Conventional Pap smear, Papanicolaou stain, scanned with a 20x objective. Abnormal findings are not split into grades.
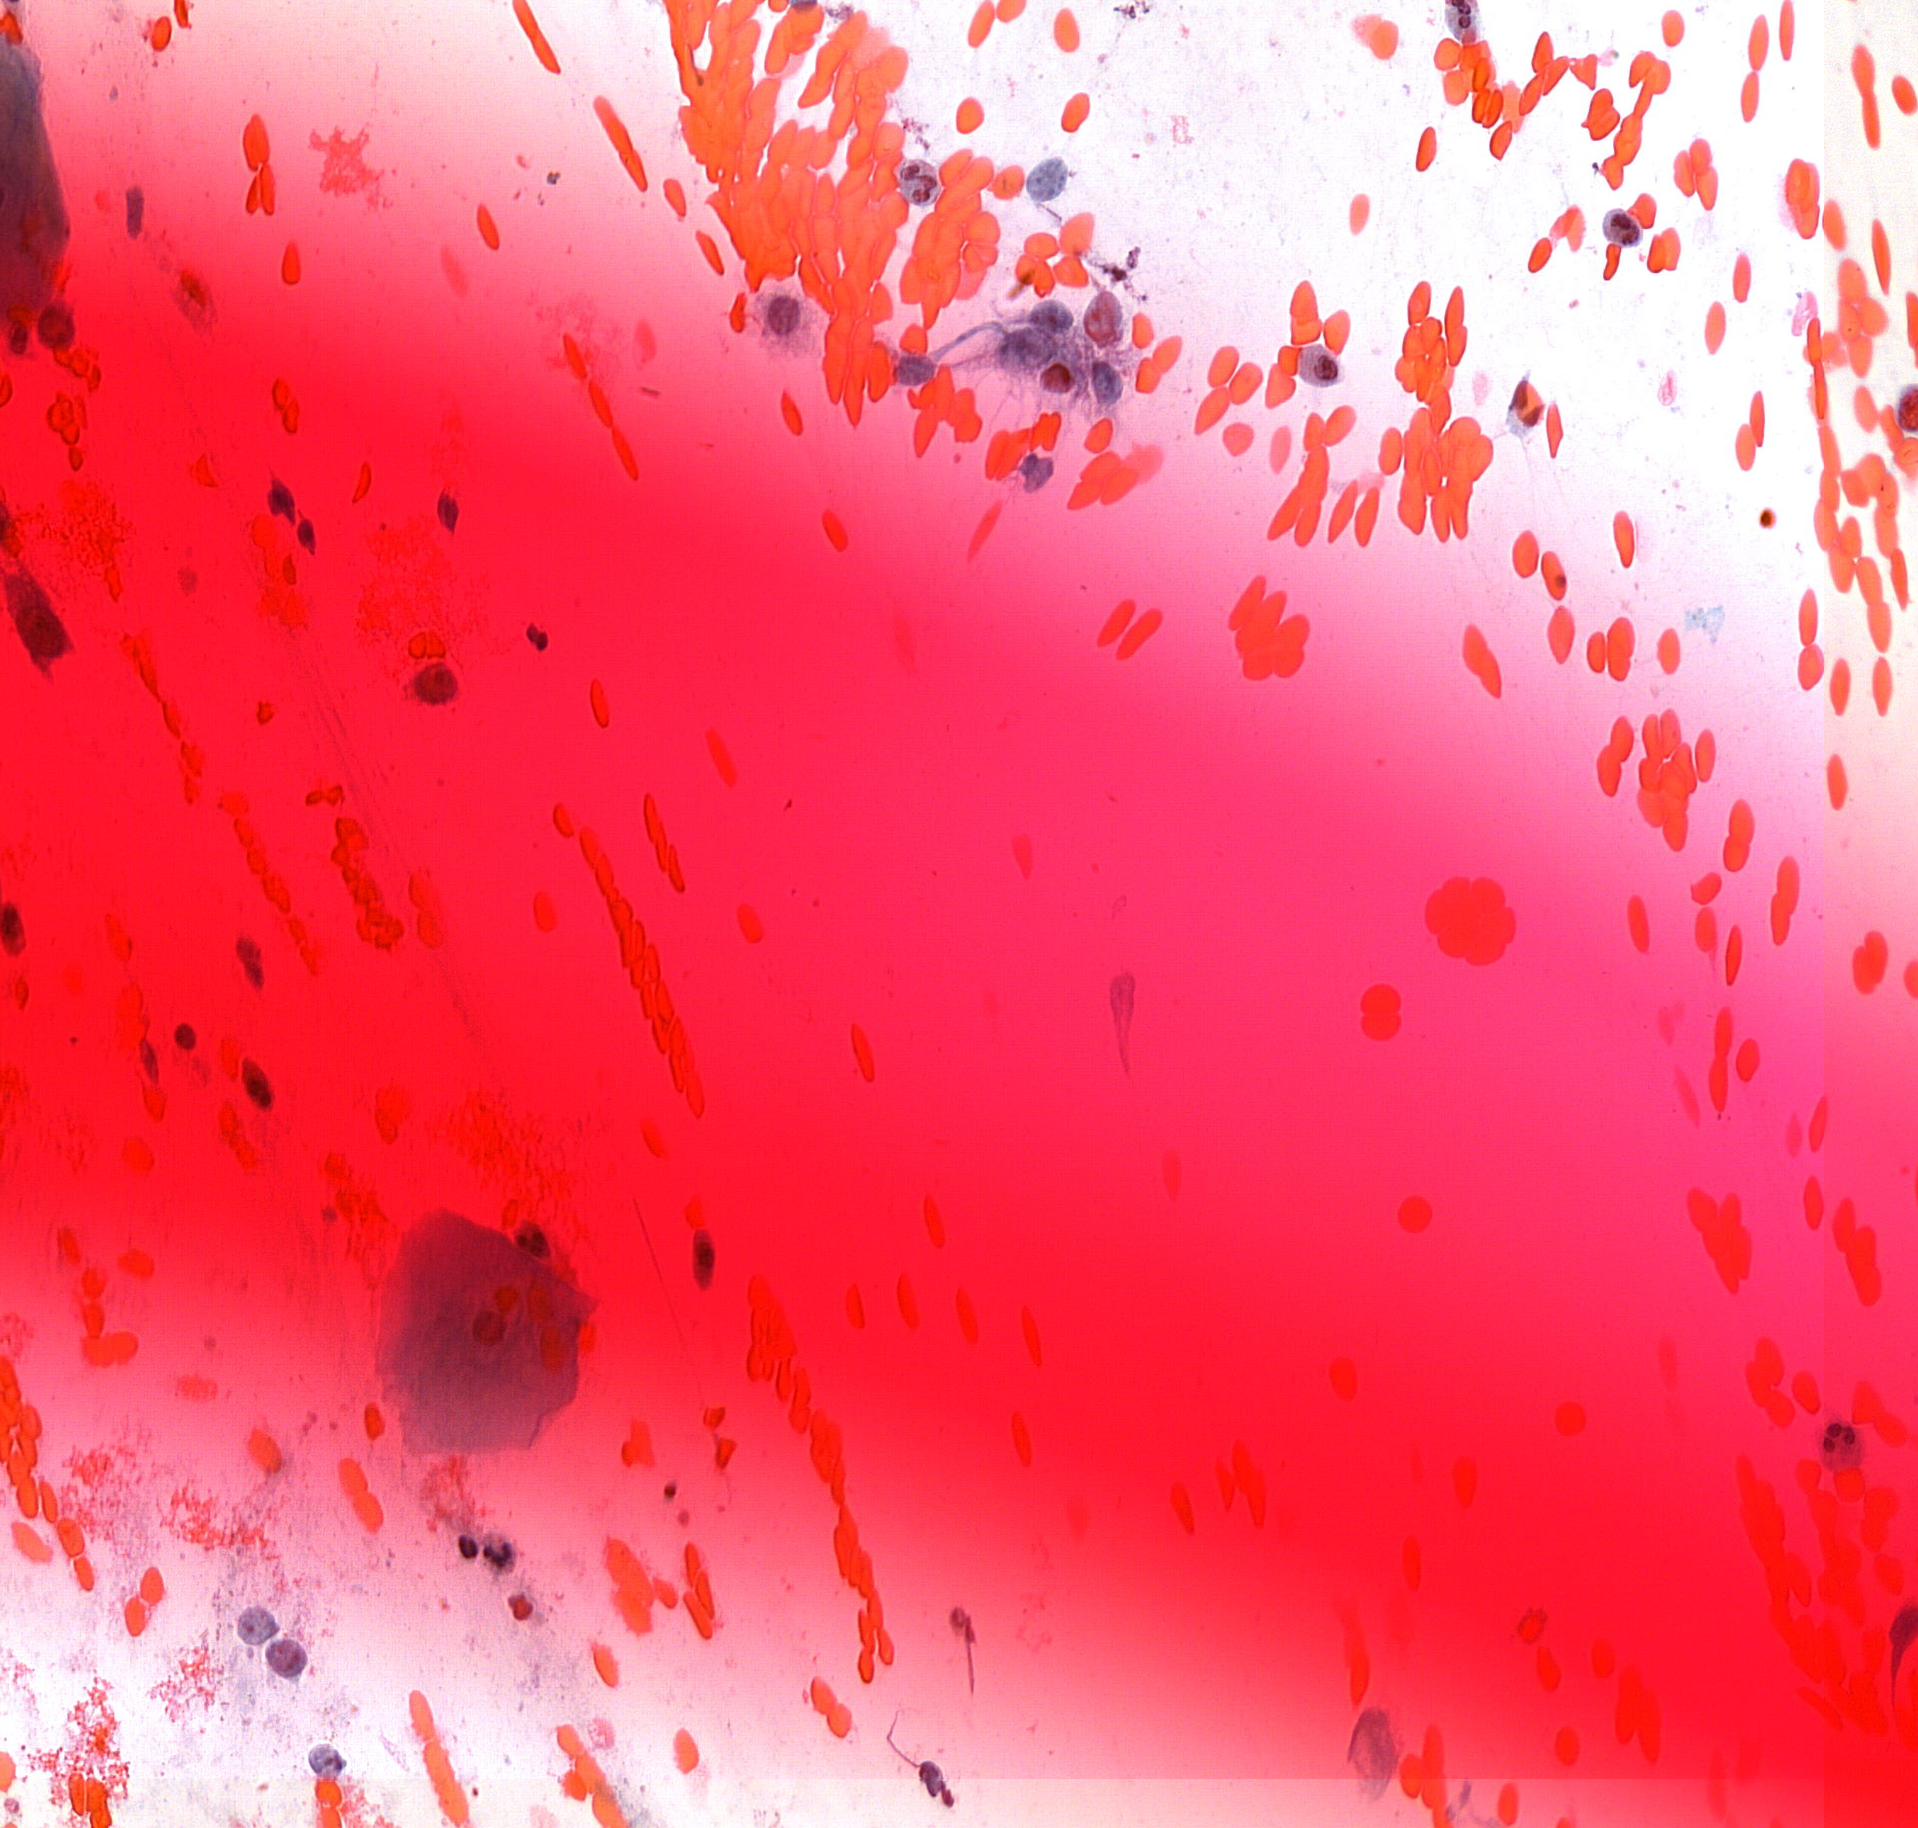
Interpretation: unsuitable for assessment.